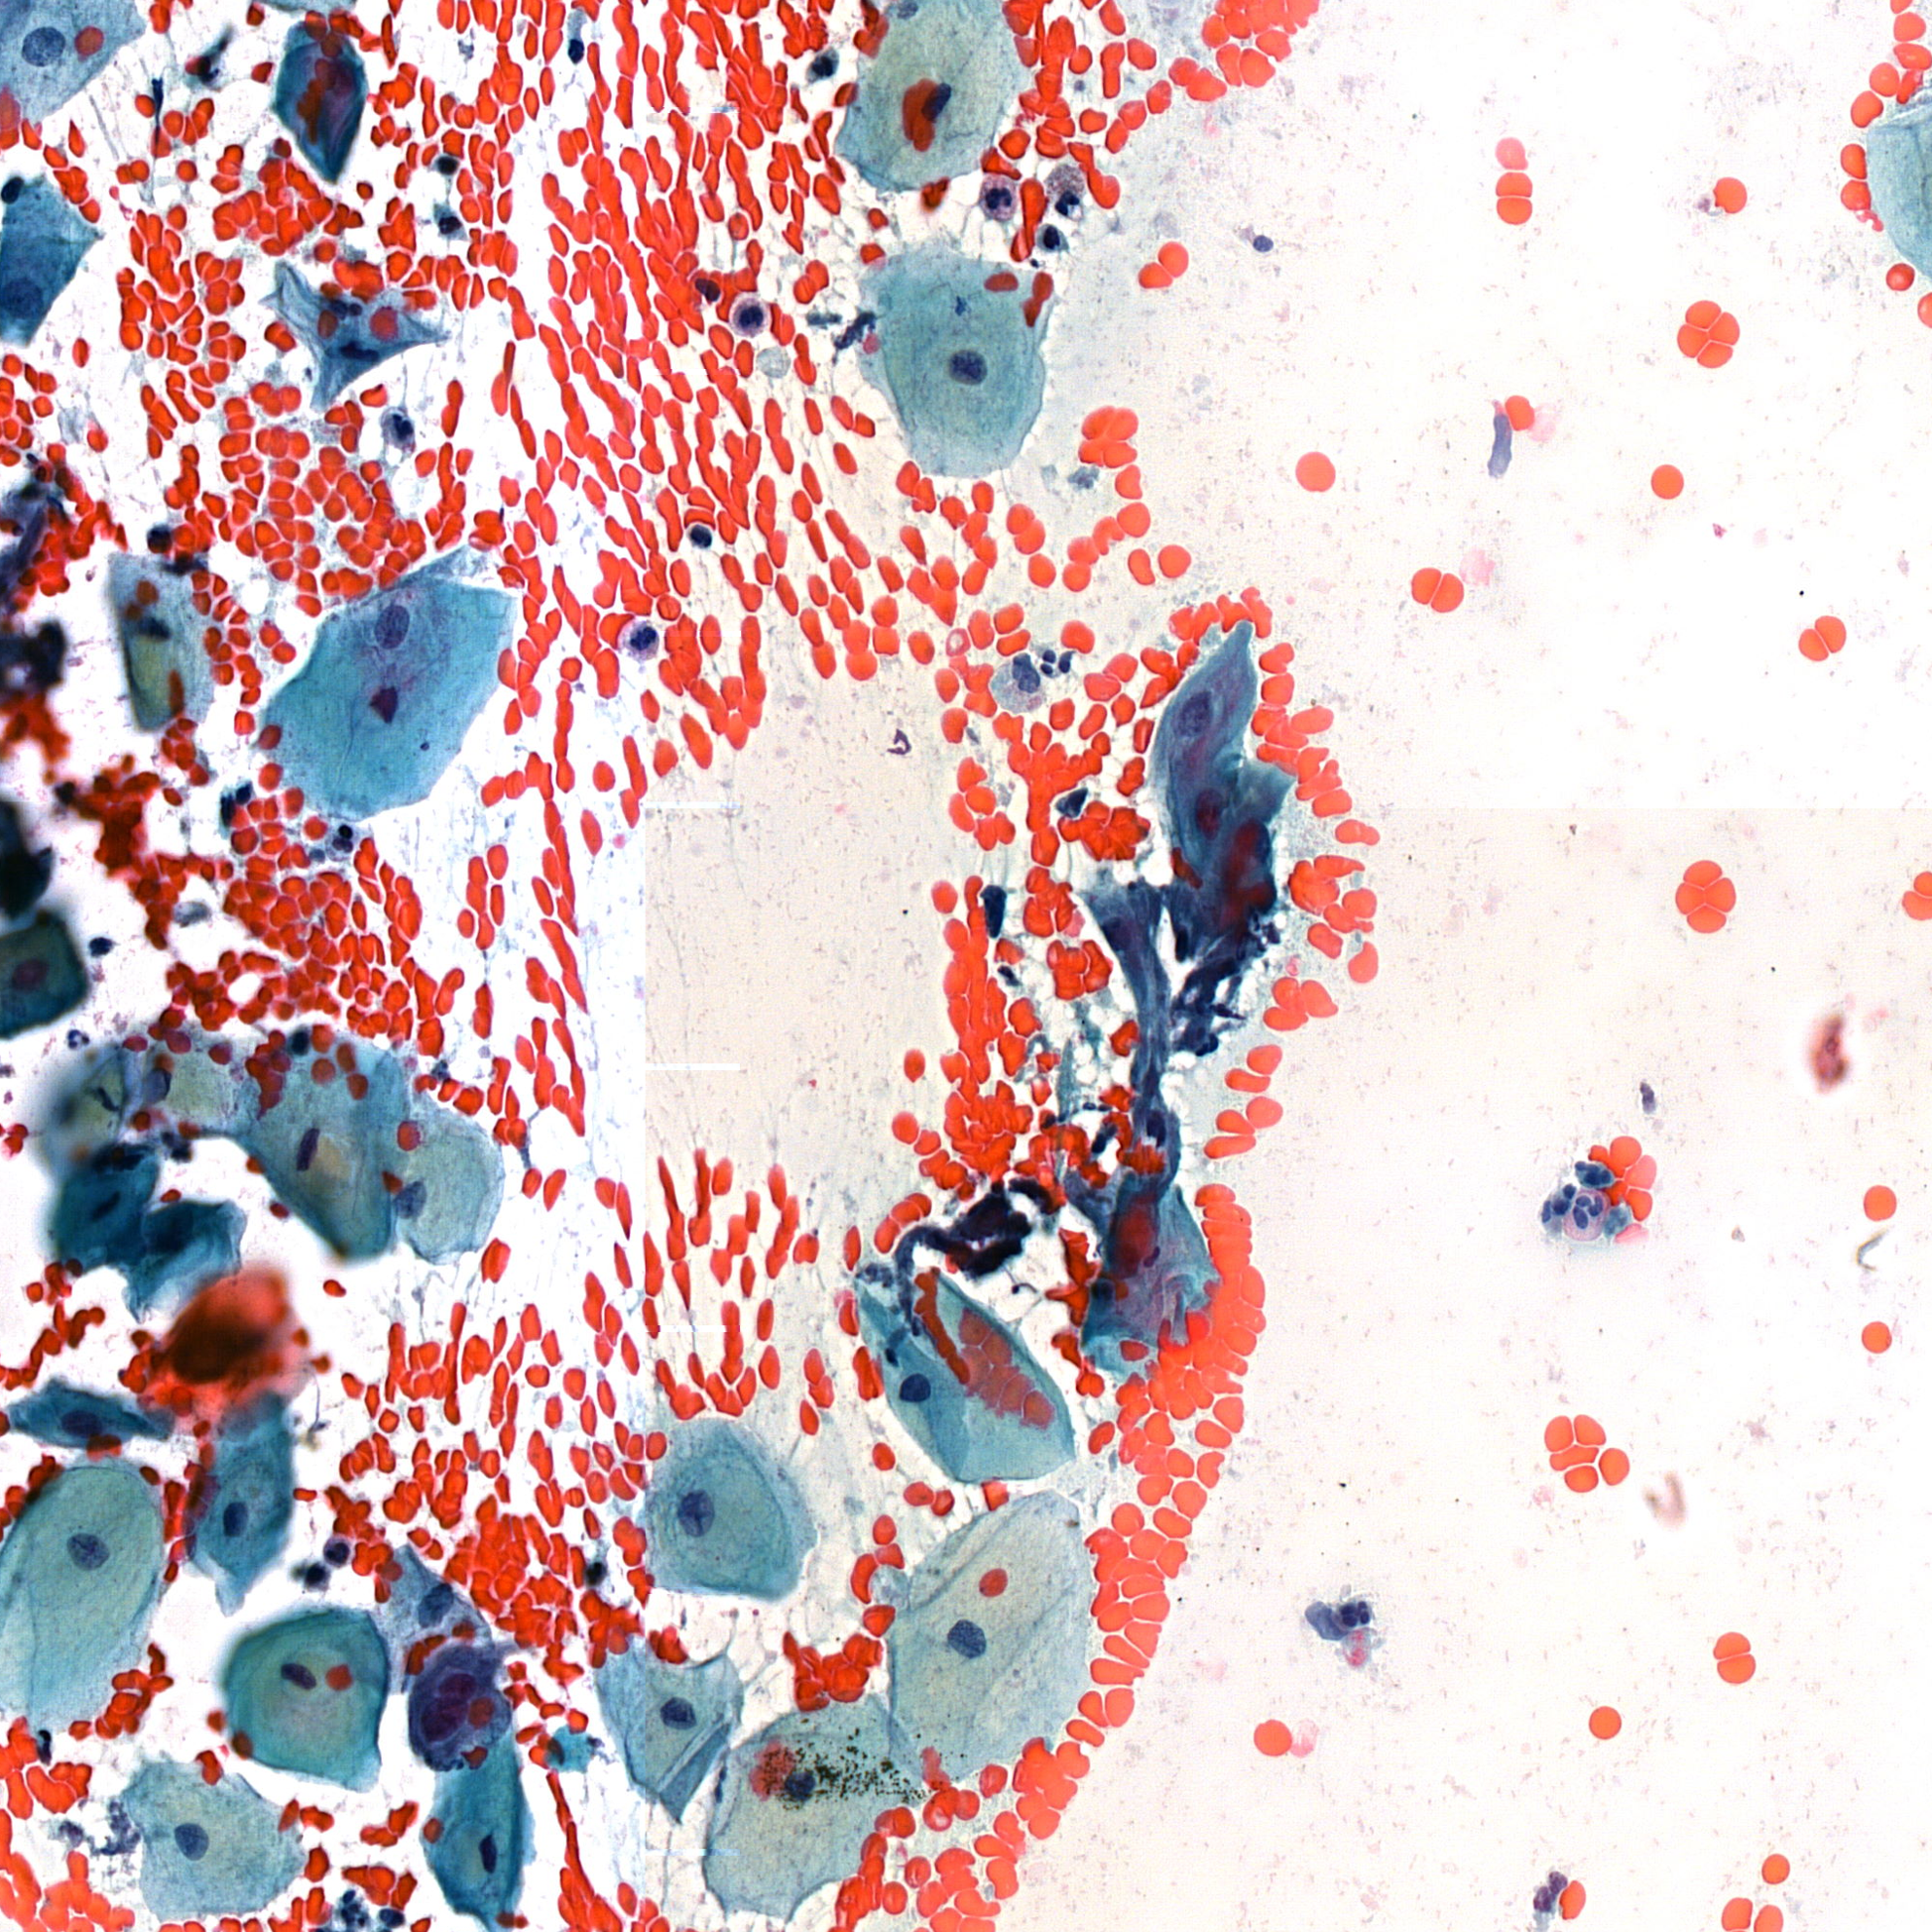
Digitized Pap smear, conventional preparation.
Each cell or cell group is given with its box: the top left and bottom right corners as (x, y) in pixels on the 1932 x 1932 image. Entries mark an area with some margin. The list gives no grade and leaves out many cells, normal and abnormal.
Epithelial cell abnormality at (1063, 577), (1350, 930)
No epithelial abnormality (NILM) at (23, 1670), (425, 1931)